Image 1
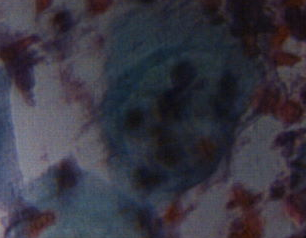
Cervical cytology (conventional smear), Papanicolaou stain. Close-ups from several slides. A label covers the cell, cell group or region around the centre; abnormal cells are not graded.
Seen here: unsuitable for assessment.
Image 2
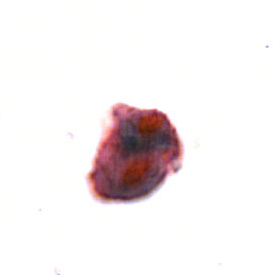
Read as unsuitable for assessment.